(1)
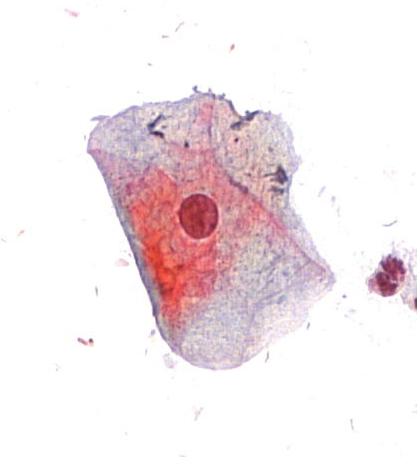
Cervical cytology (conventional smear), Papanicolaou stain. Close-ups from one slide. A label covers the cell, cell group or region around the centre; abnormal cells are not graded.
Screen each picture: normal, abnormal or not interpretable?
Seen here: no epithelial abnormality (NILM).
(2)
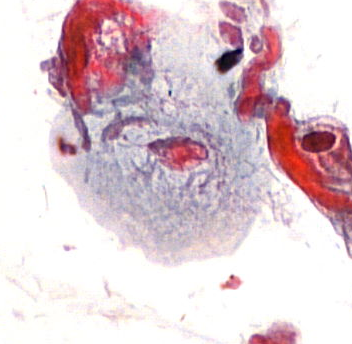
Interpretation: no epithelial abnormality (NILM).
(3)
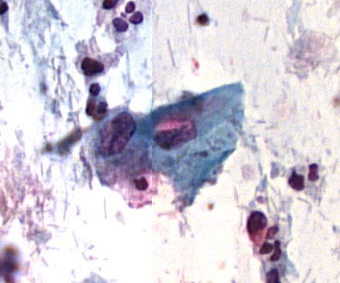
Seen here: no epithelial abnormality (NILM).
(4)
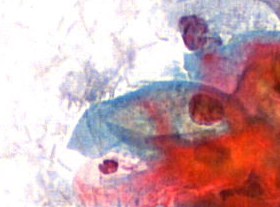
Interpretation: no epithelial abnormality (NILM).
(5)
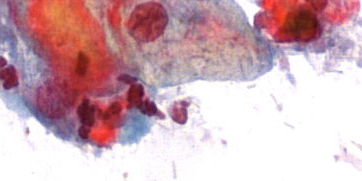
Seen here: no epithelial abnormality (NILM).
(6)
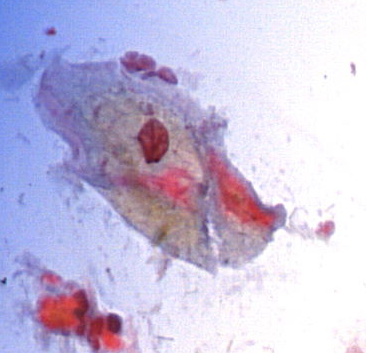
Classified as no epithelial abnormality (NILM).
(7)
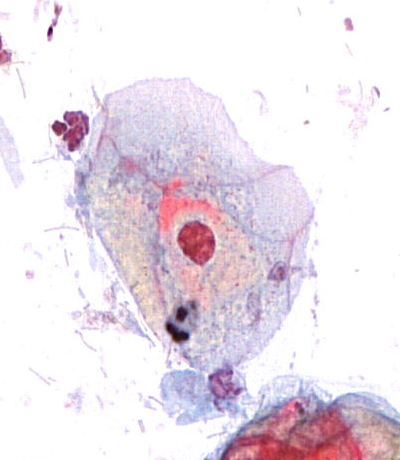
Interpretation: no epithelial abnormality (NILM).
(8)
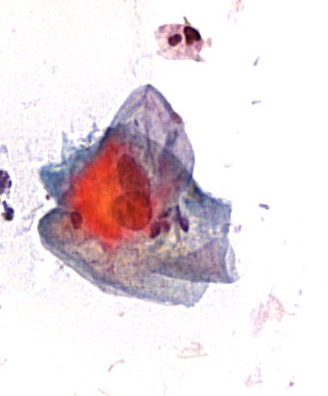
Classified as no epithelial abnormality (NILM).